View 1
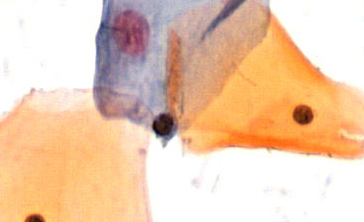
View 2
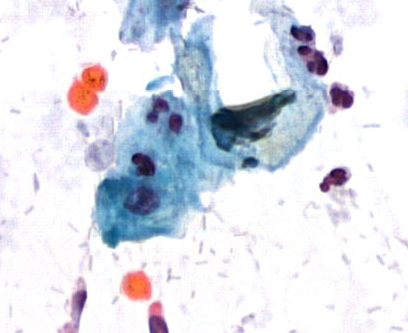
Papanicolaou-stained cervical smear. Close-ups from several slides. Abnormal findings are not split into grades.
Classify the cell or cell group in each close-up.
View 1: no epithelial abnormality (NILM)
View 2: no epithelial abnormality (NILM)